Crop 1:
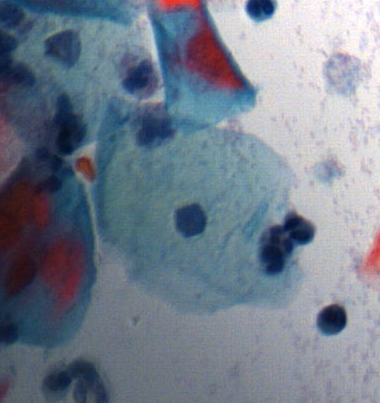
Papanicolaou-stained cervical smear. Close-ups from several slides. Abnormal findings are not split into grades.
Classified as negative for intraepithelial lesion or malignancy (NILM).
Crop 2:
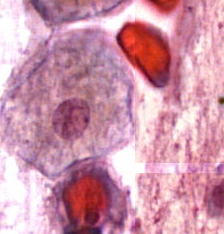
Read as negative for intraepithelial lesion or malignancy (NILM).
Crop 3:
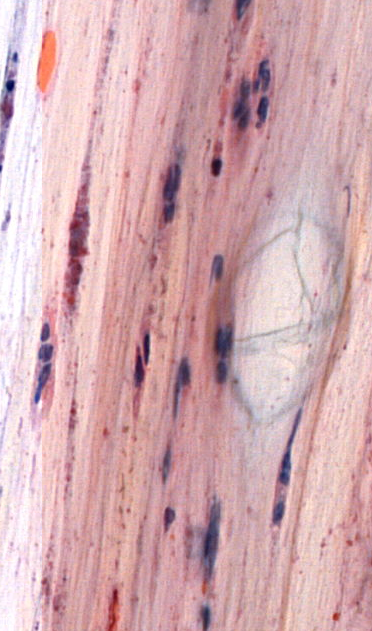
Not interpretable.